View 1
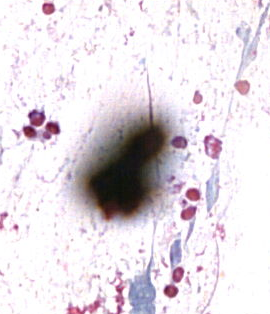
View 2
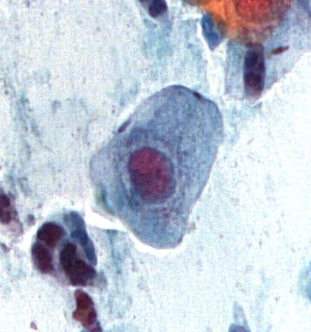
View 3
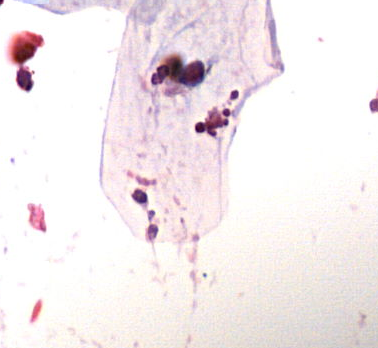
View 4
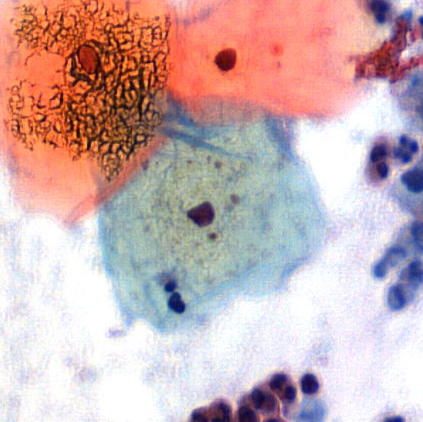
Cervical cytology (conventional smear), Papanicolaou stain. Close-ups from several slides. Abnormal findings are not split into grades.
View 1: unsuitable for assessment
View 2: epithelial cell abnormality
View 3: normal, NILM
View 4: normal, NILM